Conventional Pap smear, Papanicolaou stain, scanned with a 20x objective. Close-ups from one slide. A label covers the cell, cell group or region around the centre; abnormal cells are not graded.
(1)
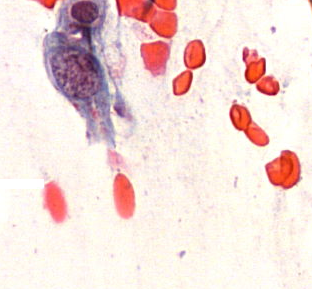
Read as abnormal cells (epithelial cell abnormality).
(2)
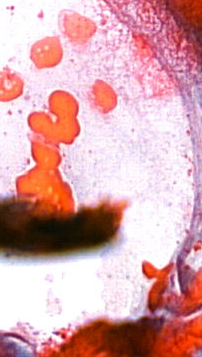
Interpretation: not interpretable.
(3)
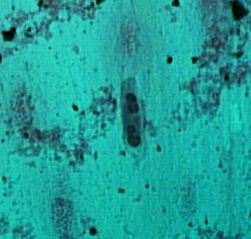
Classified as not interpretable.
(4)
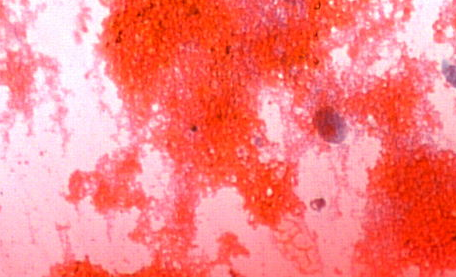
Seen here: not interpretable.
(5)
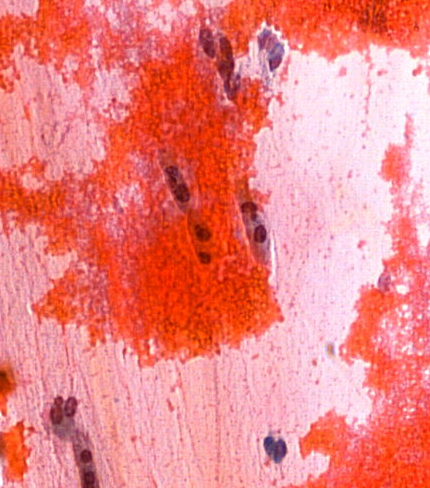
Not interpretable.
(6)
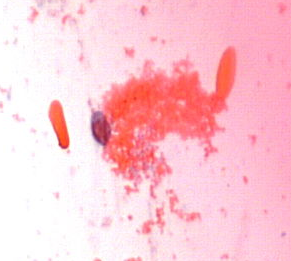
Interpretation: not interpretable.
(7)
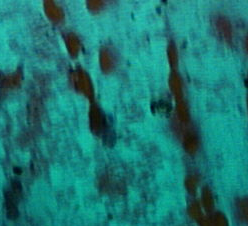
Read as not interpretable.
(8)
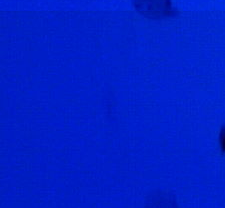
Classified as not interpretable.